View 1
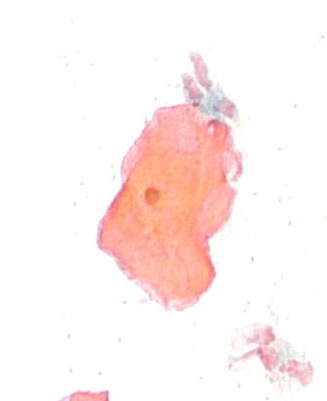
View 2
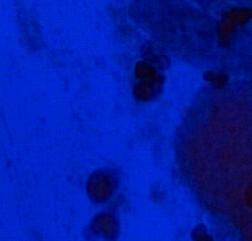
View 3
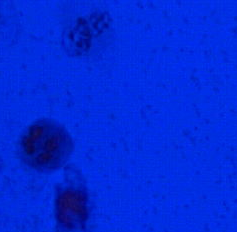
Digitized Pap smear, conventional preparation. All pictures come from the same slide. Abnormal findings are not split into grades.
View 1: normal cells (NILM)
View 2: not suitable for evaluation
View 3: not suitable for evaluation